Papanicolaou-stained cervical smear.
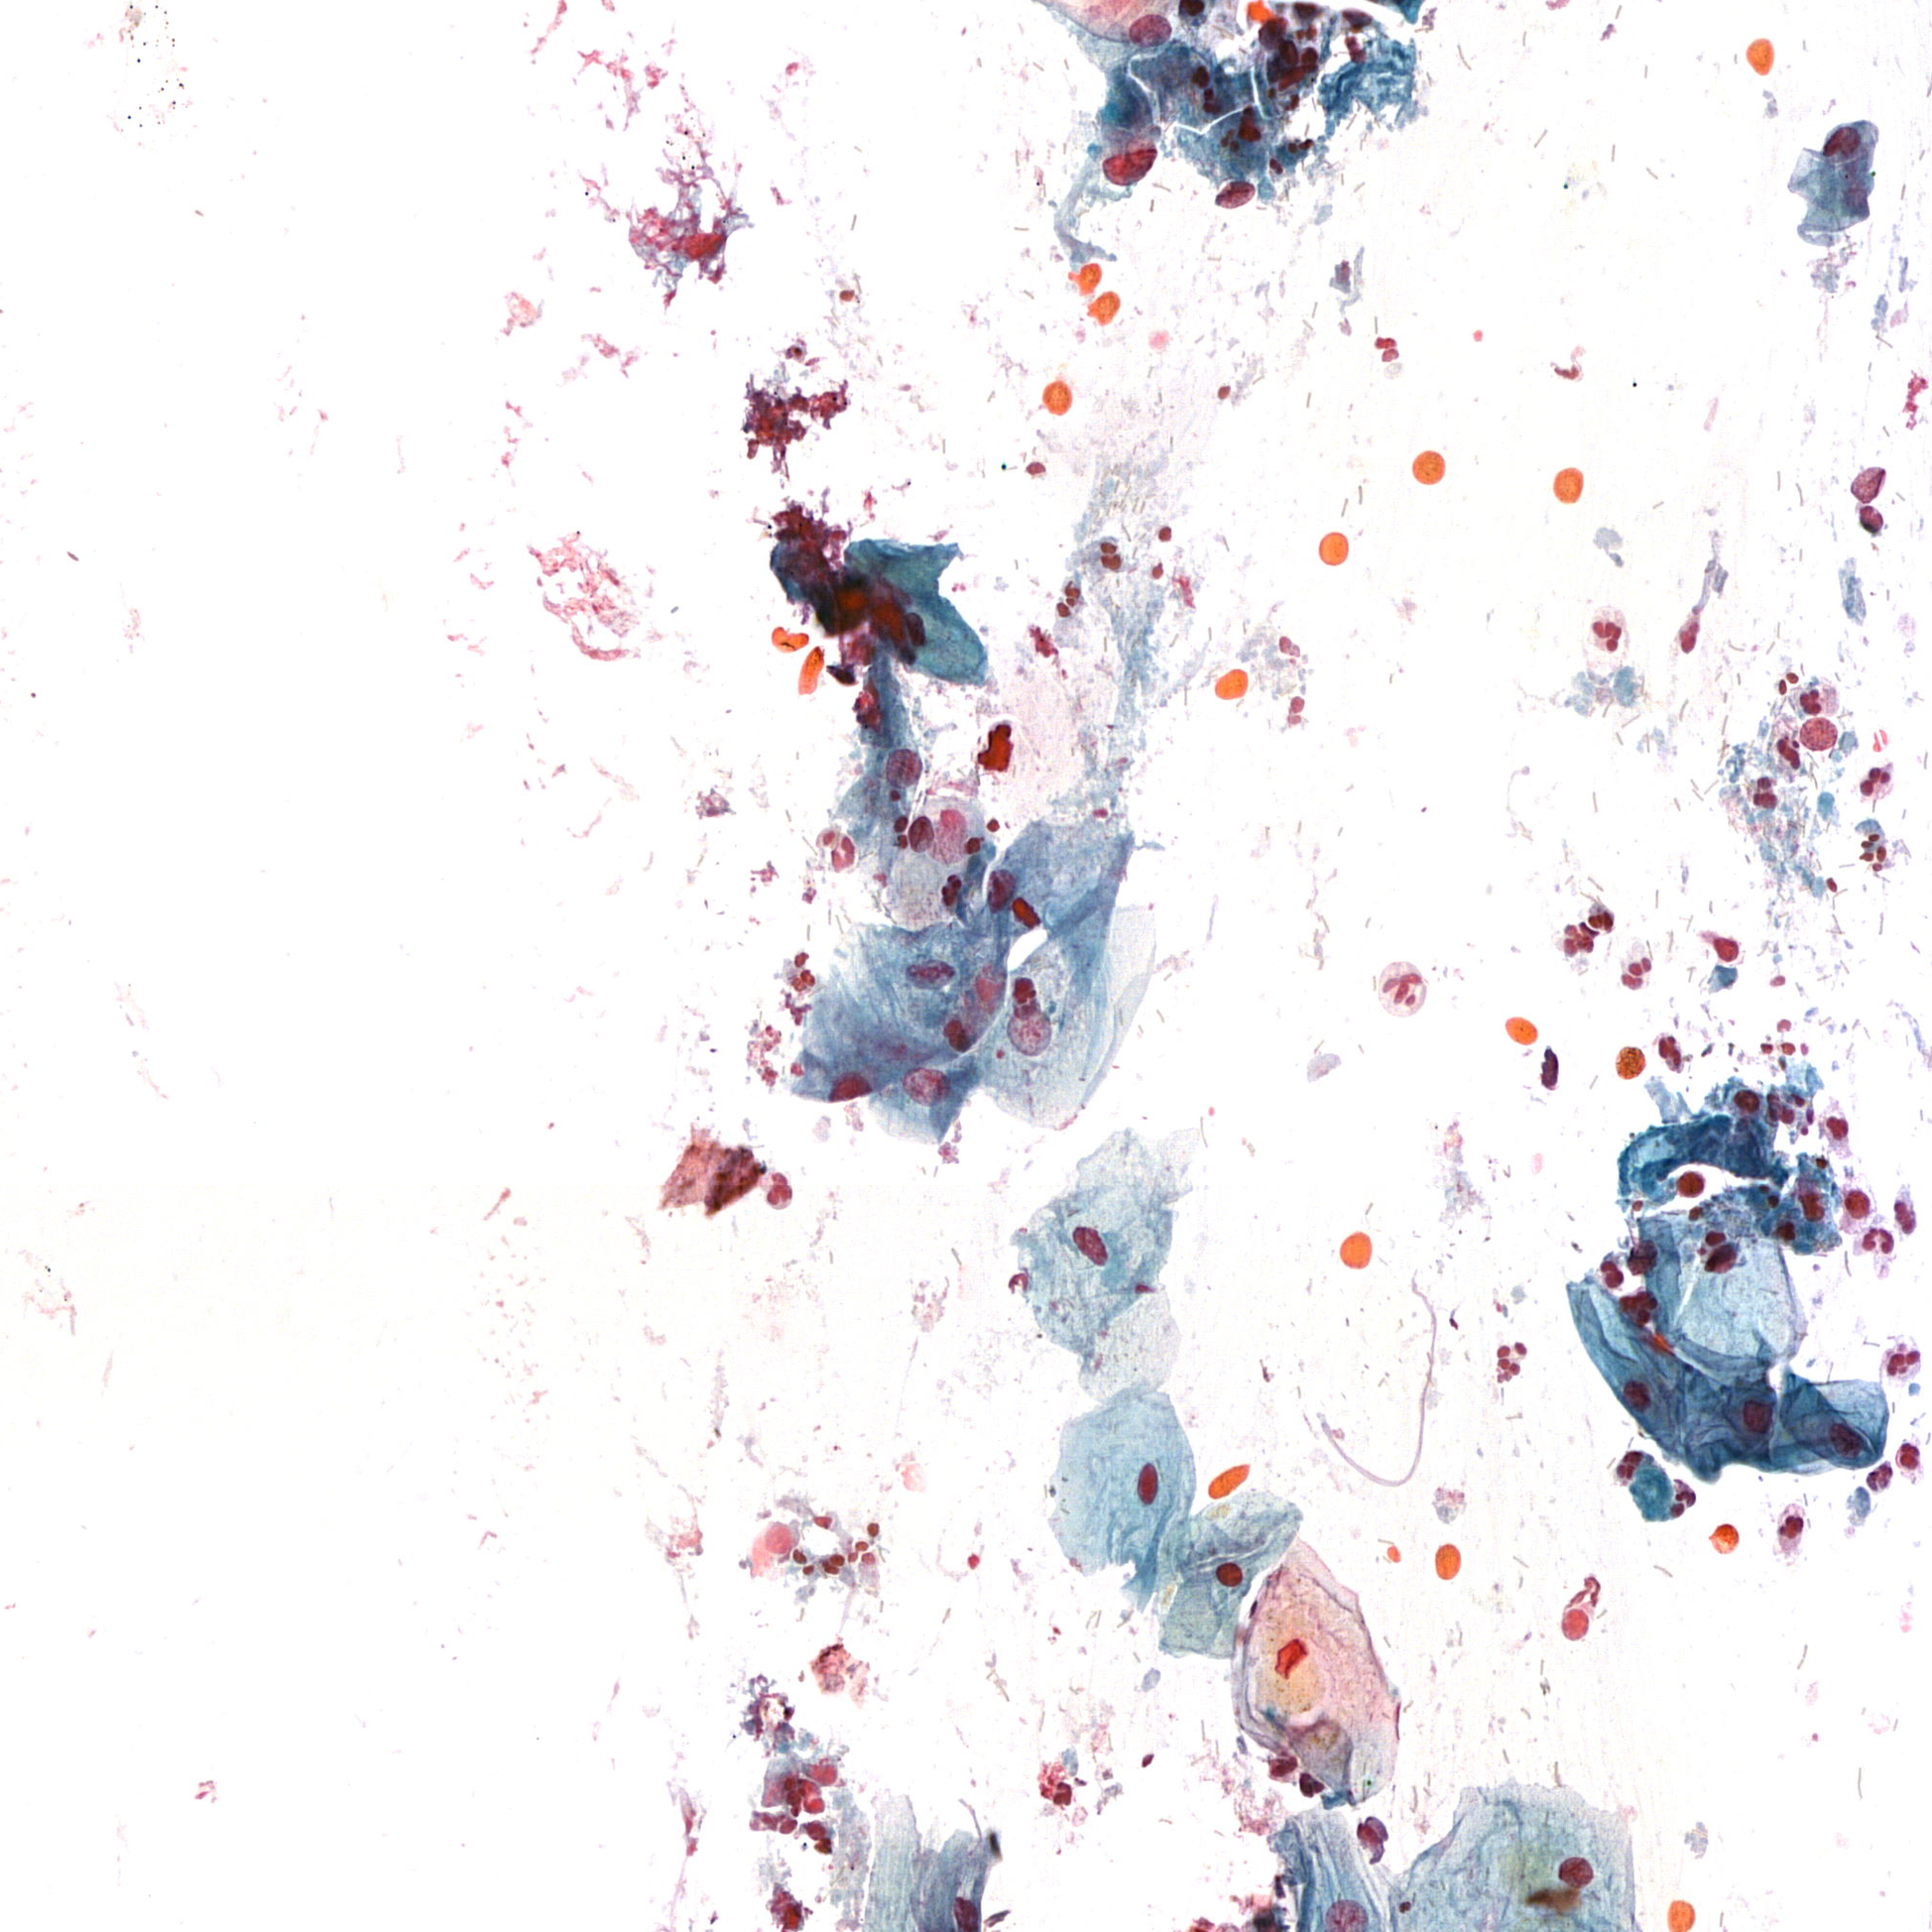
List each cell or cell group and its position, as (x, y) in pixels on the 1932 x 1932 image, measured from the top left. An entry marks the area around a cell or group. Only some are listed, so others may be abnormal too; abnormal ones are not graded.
Normal cells (NILM) at (1102, 1268)
Normal cells (NILM) at (1709, 1338)
Normal cells (NILM) at (1126, 1477)
Normal cells (NILM) at (1516, 1861)